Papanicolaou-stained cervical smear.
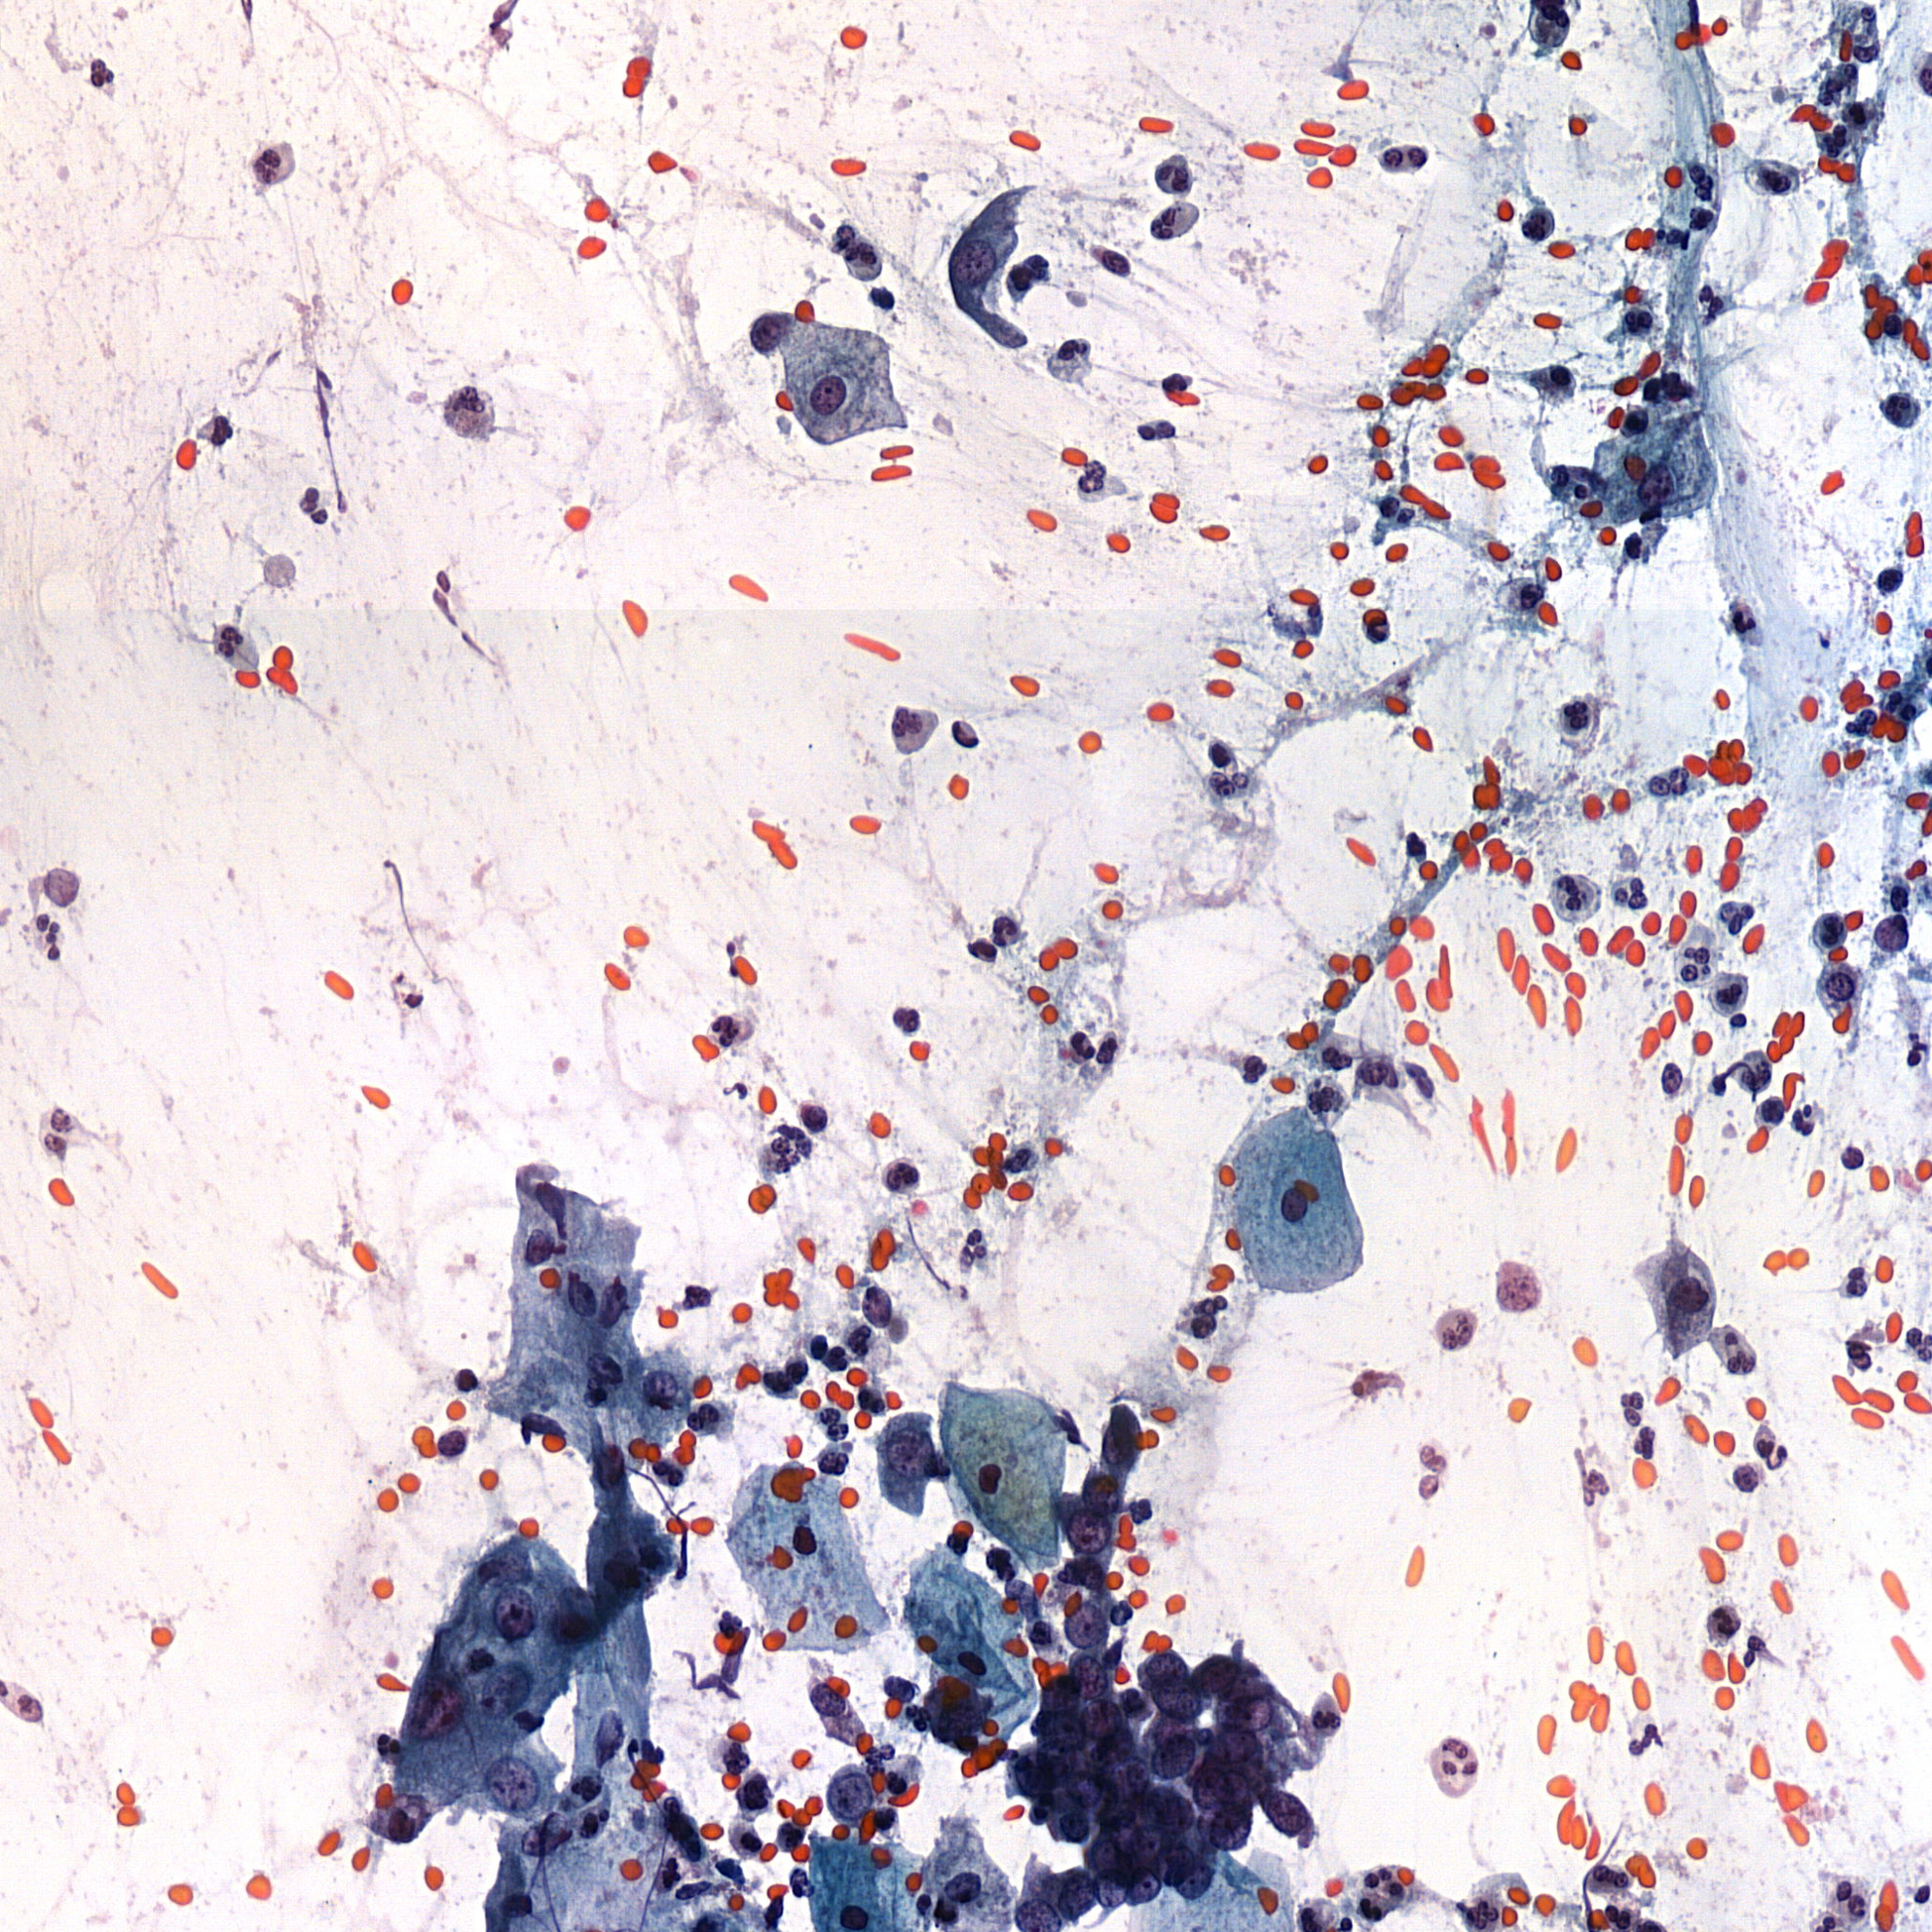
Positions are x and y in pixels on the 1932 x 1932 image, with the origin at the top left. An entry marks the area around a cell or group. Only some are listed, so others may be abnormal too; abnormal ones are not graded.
Normal cells (NILM): x=841, y=383; x=1645, y=440; x=1292, y=1207; x=589, y=1335